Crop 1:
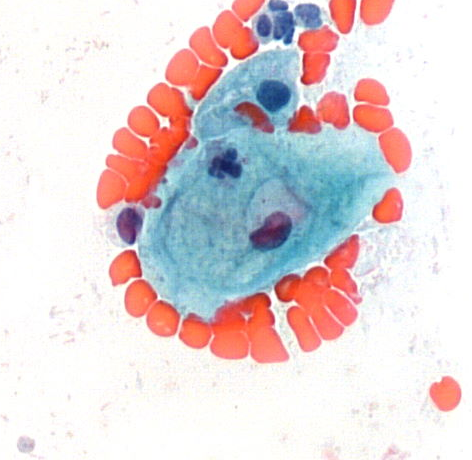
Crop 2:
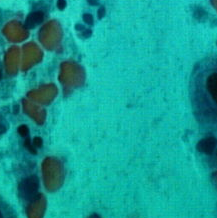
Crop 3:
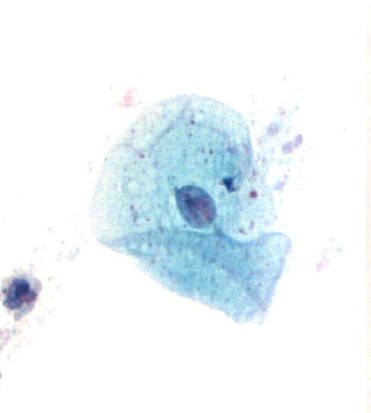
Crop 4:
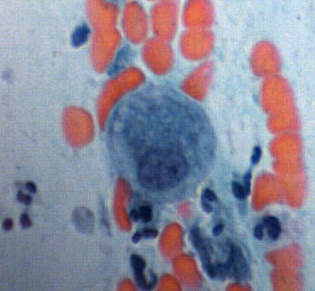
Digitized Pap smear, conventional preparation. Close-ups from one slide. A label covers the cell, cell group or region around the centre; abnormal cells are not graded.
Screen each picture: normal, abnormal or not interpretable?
Crop 1: normal cells (NILM)
Crop 2: not suitable for evaluation
Crop 3: normal cells (NILM)
Crop 4: normal cells (NILM)